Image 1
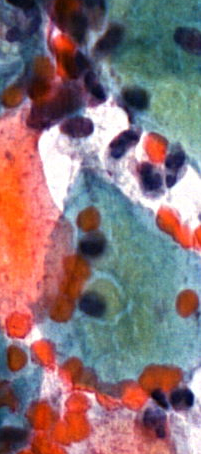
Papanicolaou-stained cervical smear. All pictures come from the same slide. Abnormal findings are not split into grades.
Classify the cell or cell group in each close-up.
No epithelial abnormality (NILM).
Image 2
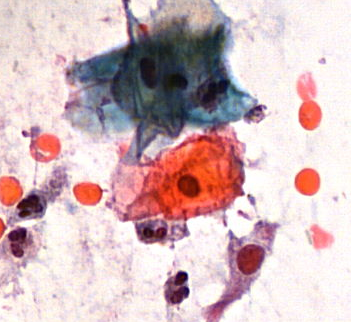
Read as no epithelial abnormality (NILM).
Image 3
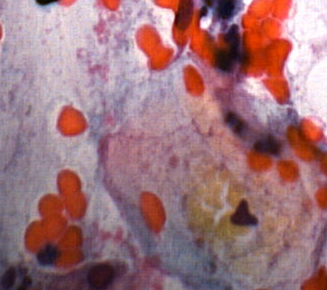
Interpretation: no epithelial abnormality (NILM).
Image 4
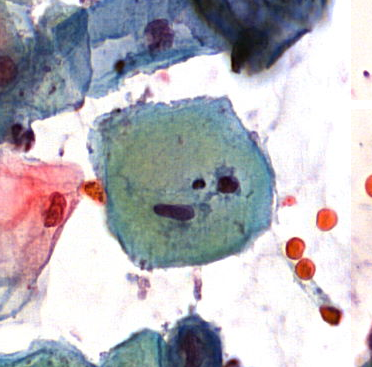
Read as no epithelial abnormality (NILM).
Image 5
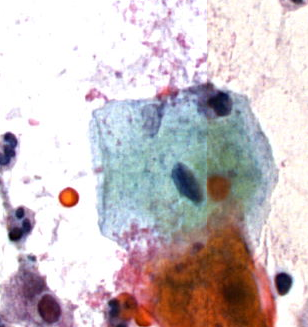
Interpretation: no epithelial abnormality (NILM).
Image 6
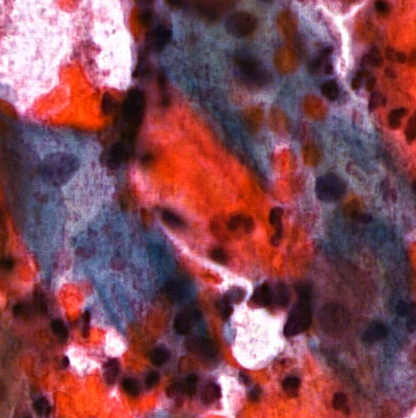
Seen here: no epithelial abnormality (NILM).
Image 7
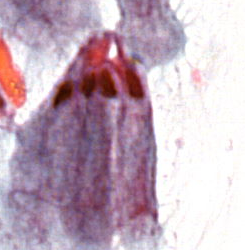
No epithelial abnormality (NILM).
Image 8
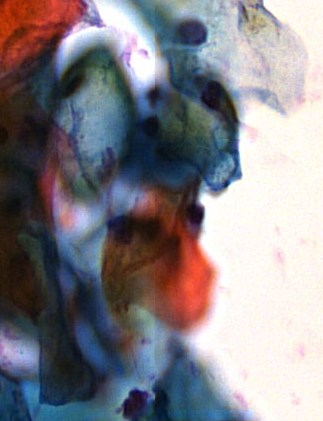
Classified as no epithelial abnormality (NILM).